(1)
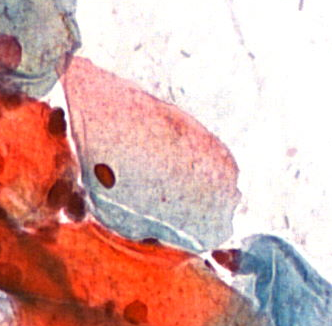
Cervical cytology (conventional smear), Papanicolaou stain.
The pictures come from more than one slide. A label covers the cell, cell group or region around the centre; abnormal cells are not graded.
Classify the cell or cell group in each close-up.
Interpretation: normal, NILM.
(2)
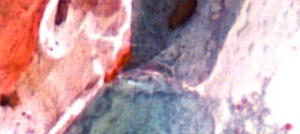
Interpretation: unsuitable for assessment.
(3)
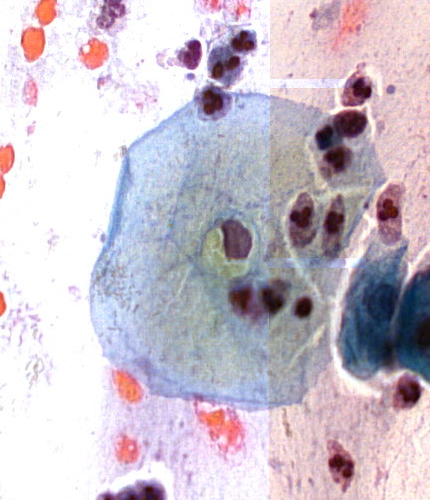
Classified as normal, NILM.